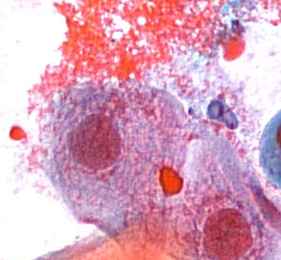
Conventional Pap smear, Papanicolaou stain, scanned with a 20x objective.
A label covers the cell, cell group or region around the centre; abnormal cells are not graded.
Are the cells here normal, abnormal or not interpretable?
Read as epithelial cell abnormality.